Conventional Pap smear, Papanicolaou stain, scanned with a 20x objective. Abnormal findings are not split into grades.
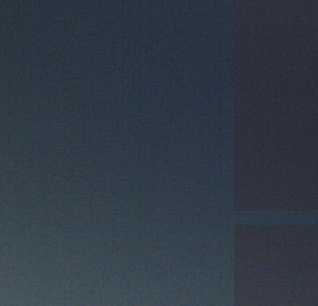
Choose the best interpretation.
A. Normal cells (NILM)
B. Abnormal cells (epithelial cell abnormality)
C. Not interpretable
C. Not interpretable